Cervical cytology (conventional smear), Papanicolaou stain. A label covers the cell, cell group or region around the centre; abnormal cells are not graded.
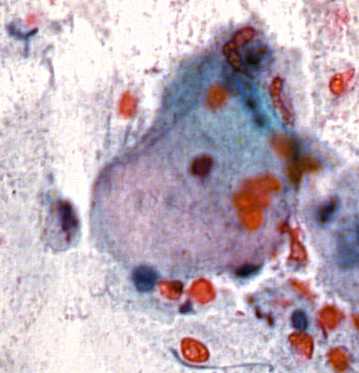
Seen here: not interpretable.